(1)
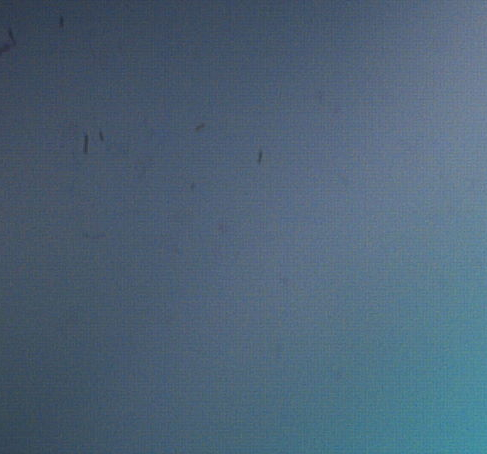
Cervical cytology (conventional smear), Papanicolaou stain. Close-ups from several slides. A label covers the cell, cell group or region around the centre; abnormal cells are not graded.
{"screening_result": "not interpretable"}
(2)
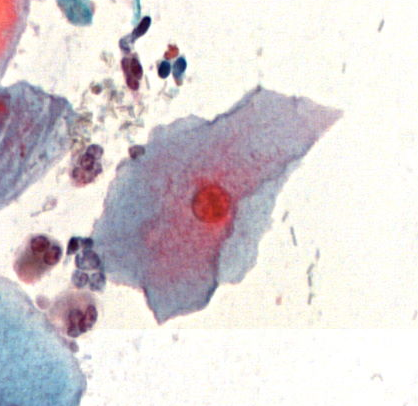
{"screening_result": "normal cells (NILM)"}
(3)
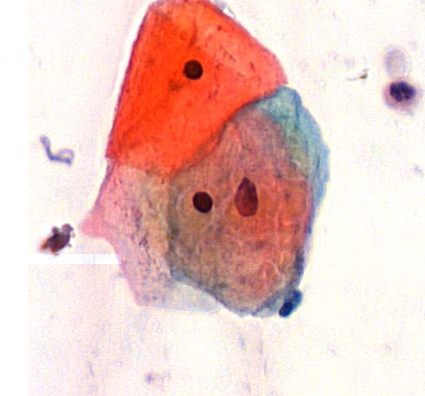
{"screening_result": "normal cells (NILM)"}
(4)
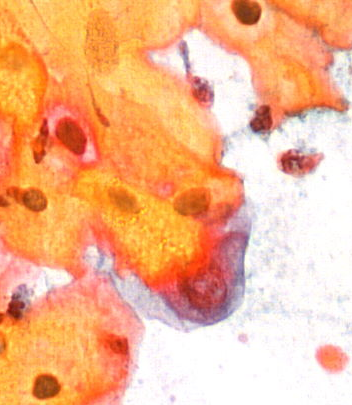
{"screening_result": "abnormal cells (epithelial cell abnormality)"}
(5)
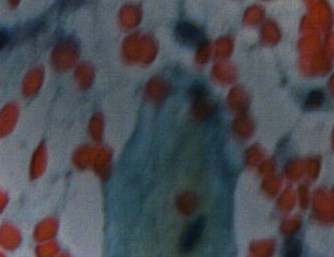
{"screening_result": "normal cells (NILM)"}
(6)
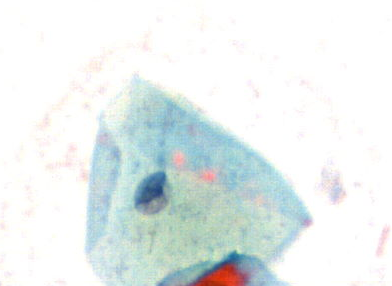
{"screening_result": "normal cells (NILM)"}